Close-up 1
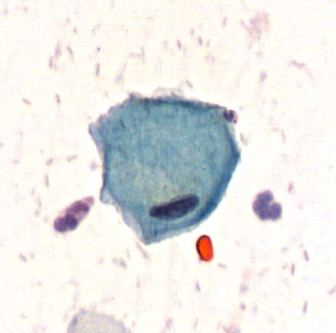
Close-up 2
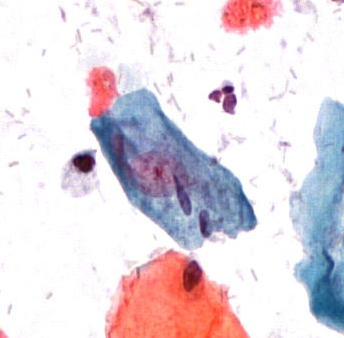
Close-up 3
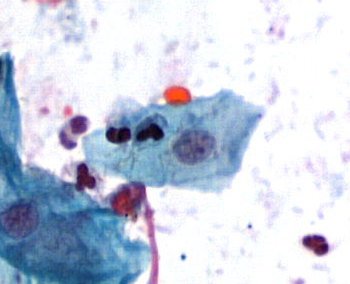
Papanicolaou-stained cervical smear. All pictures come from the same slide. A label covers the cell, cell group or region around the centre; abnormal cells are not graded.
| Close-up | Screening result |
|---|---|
| 1 | normal, NILM |
| 2 | normal, NILM |
| 3 | normal, NILM |